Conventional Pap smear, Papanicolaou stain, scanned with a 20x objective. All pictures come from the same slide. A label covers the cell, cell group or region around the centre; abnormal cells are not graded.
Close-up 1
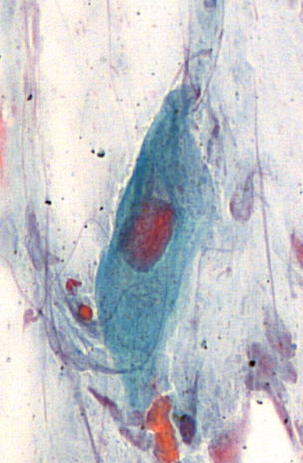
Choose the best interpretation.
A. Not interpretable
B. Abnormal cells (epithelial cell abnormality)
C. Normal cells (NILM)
B. Abnormal cells (epithelial cell abnormality)
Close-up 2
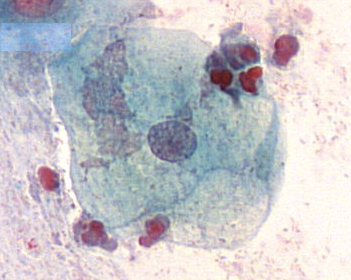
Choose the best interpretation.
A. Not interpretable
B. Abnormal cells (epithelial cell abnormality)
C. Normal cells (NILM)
C. Normal cells (NILM)
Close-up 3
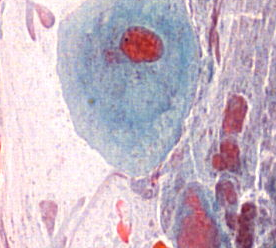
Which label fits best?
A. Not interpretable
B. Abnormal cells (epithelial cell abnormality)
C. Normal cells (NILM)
C. Normal cells (NILM)